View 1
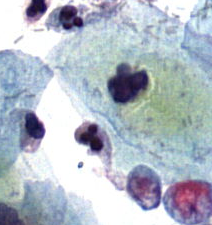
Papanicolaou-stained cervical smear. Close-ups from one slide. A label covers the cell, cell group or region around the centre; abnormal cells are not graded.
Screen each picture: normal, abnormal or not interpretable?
Seen here: not interpretable.
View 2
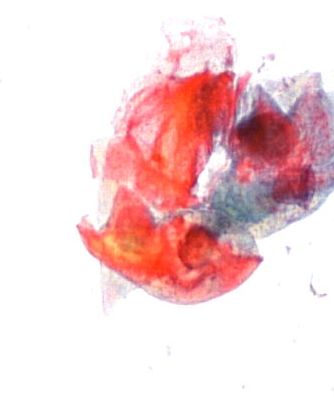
Read as abnormal cells (epithelial cell abnormality).
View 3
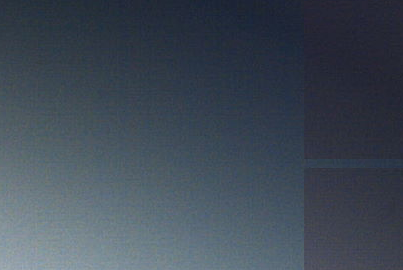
Read as not interpretable.
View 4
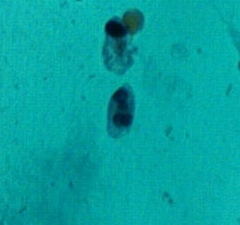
Classified as not interpretable.
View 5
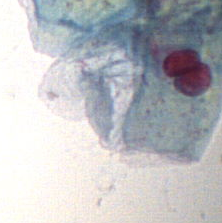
Seen here: normal cells (NILM).
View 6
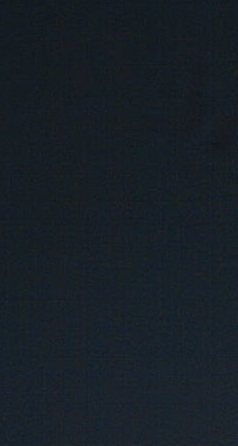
Interpretation: not interpretable.